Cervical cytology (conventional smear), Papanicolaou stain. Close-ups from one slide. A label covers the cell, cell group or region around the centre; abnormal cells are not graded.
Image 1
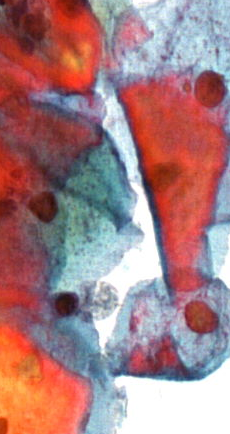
Screening result: normal cells (NILM)
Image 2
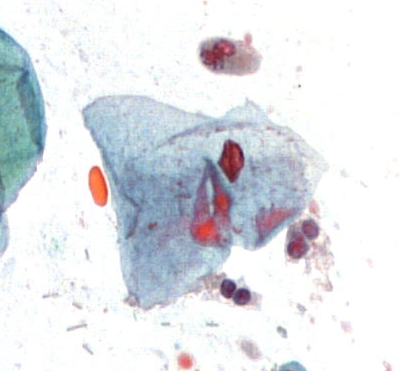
Screening result: normal cells (NILM)
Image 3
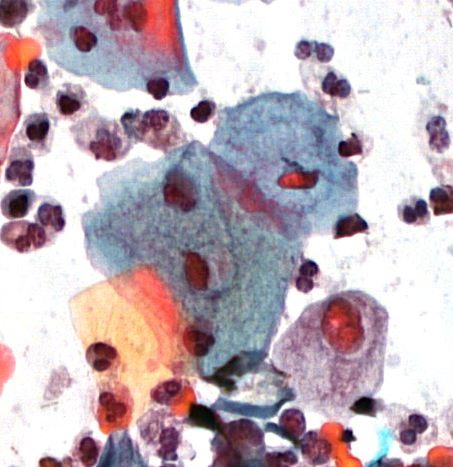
Screening result: normal cells (NILM)
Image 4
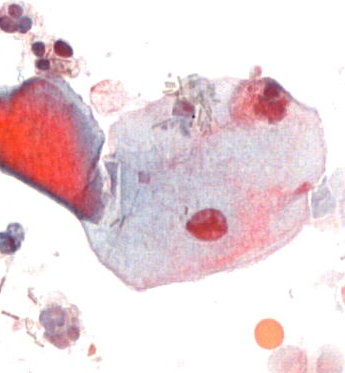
Screening result: normal cells (NILM)
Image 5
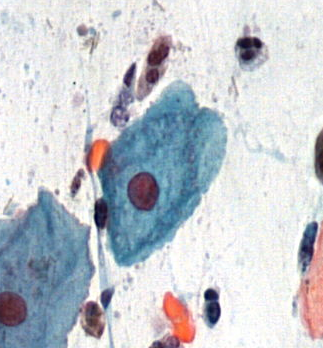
Screening result: normal cells (NILM)